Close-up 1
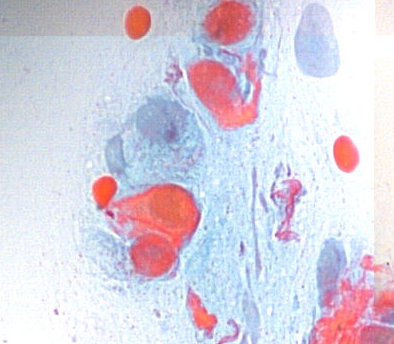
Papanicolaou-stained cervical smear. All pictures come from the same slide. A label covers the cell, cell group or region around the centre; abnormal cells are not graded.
Screening result: normal cells (NILM)
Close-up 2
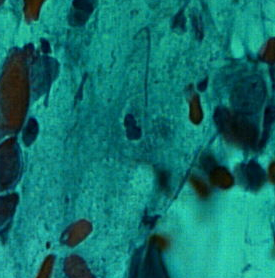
Screening result: not suitable for evaluation
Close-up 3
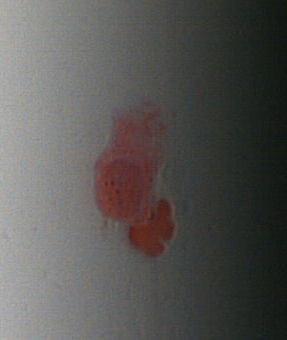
Screening result: not suitable for evaluation
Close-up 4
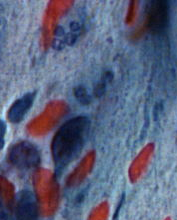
Screening result: not suitable for evaluation
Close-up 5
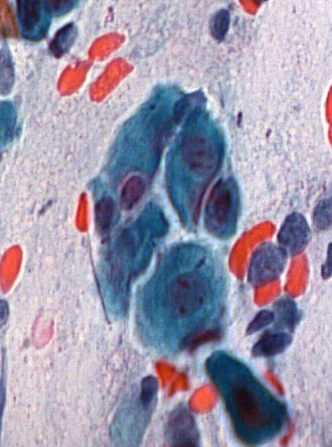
Screening result: normal cells (NILM)